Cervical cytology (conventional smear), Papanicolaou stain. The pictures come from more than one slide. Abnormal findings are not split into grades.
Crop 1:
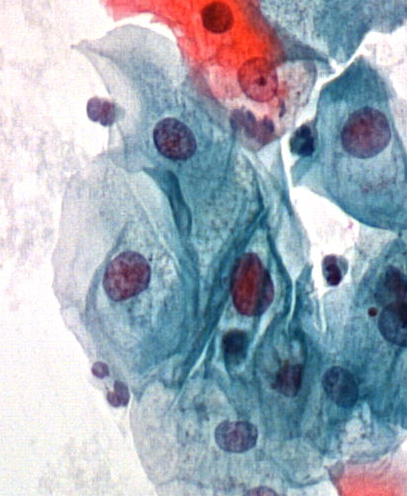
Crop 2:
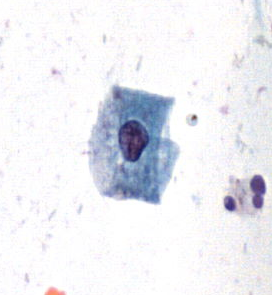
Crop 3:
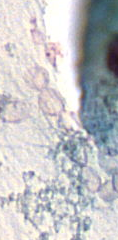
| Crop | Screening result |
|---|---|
| 1 | abnormal cells (epithelial cell abnormality) |
| 2 | abnormal cells (epithelial cell abnormality) |
| 3 | not suitable for evaluation |